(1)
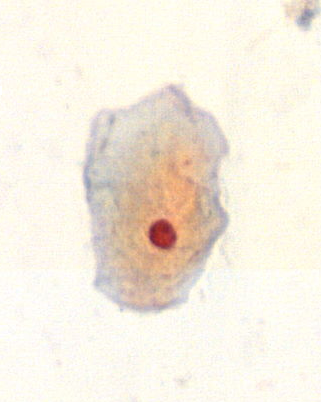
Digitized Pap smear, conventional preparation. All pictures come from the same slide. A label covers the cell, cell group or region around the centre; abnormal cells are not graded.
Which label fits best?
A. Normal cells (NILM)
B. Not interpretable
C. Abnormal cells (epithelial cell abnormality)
A. Normal cells (NILM)
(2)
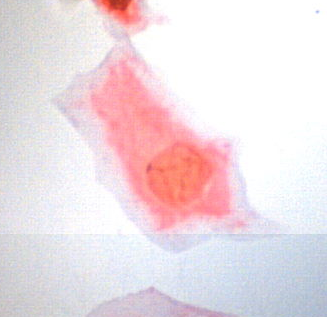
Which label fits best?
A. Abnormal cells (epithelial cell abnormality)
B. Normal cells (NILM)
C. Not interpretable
C. Not interpretable
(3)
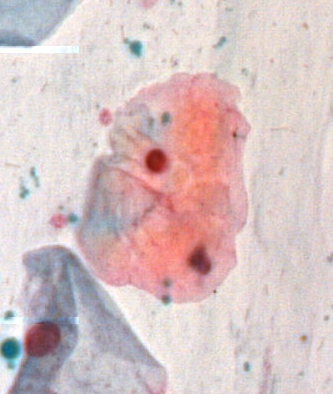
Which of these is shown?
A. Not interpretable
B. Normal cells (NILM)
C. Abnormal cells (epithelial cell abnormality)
B. Normal cells (NILM)